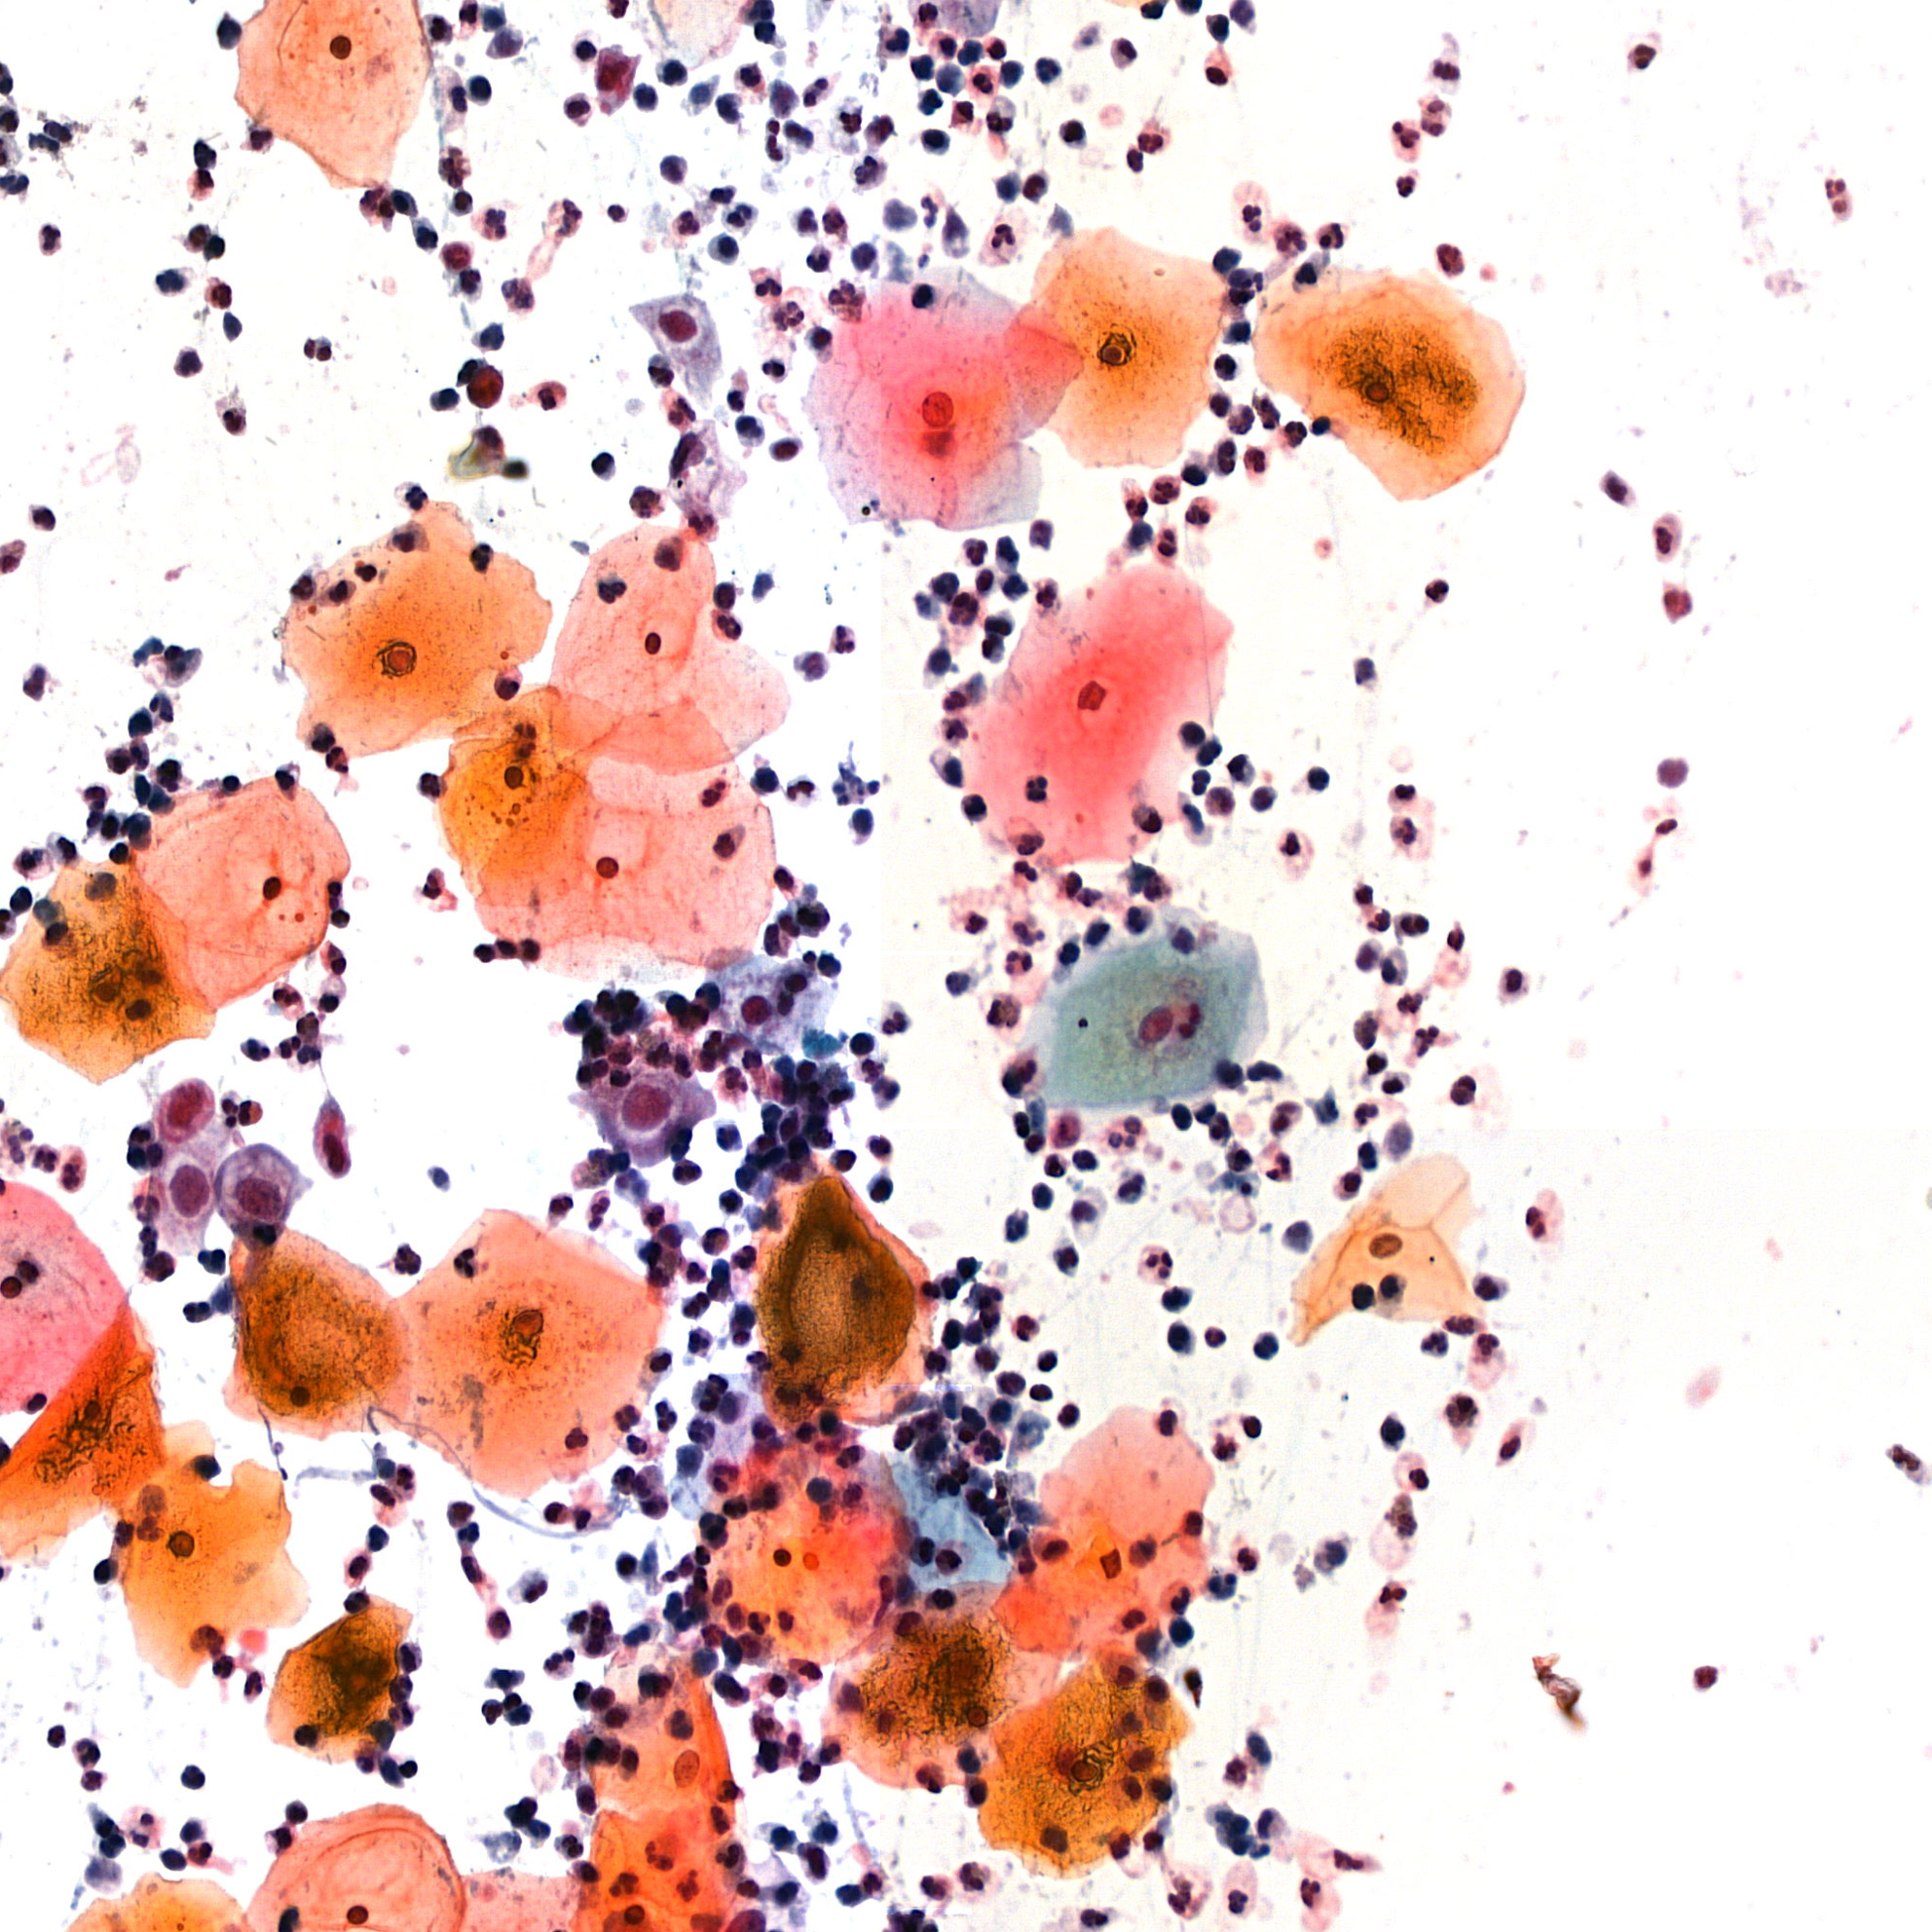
Papanicolaou-stained cervical smear.
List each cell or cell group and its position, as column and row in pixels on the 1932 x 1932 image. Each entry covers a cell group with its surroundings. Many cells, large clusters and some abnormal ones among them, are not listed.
Abnormal epithelial cells: column 719, row 29; column 690, row 346
Normal, NILM: column 351, row 124; column 1391, row 394; column 1086, row 726; column 1137, row 1022; column 1391, row 1245; column 651, row 1744; column 365, row 1873